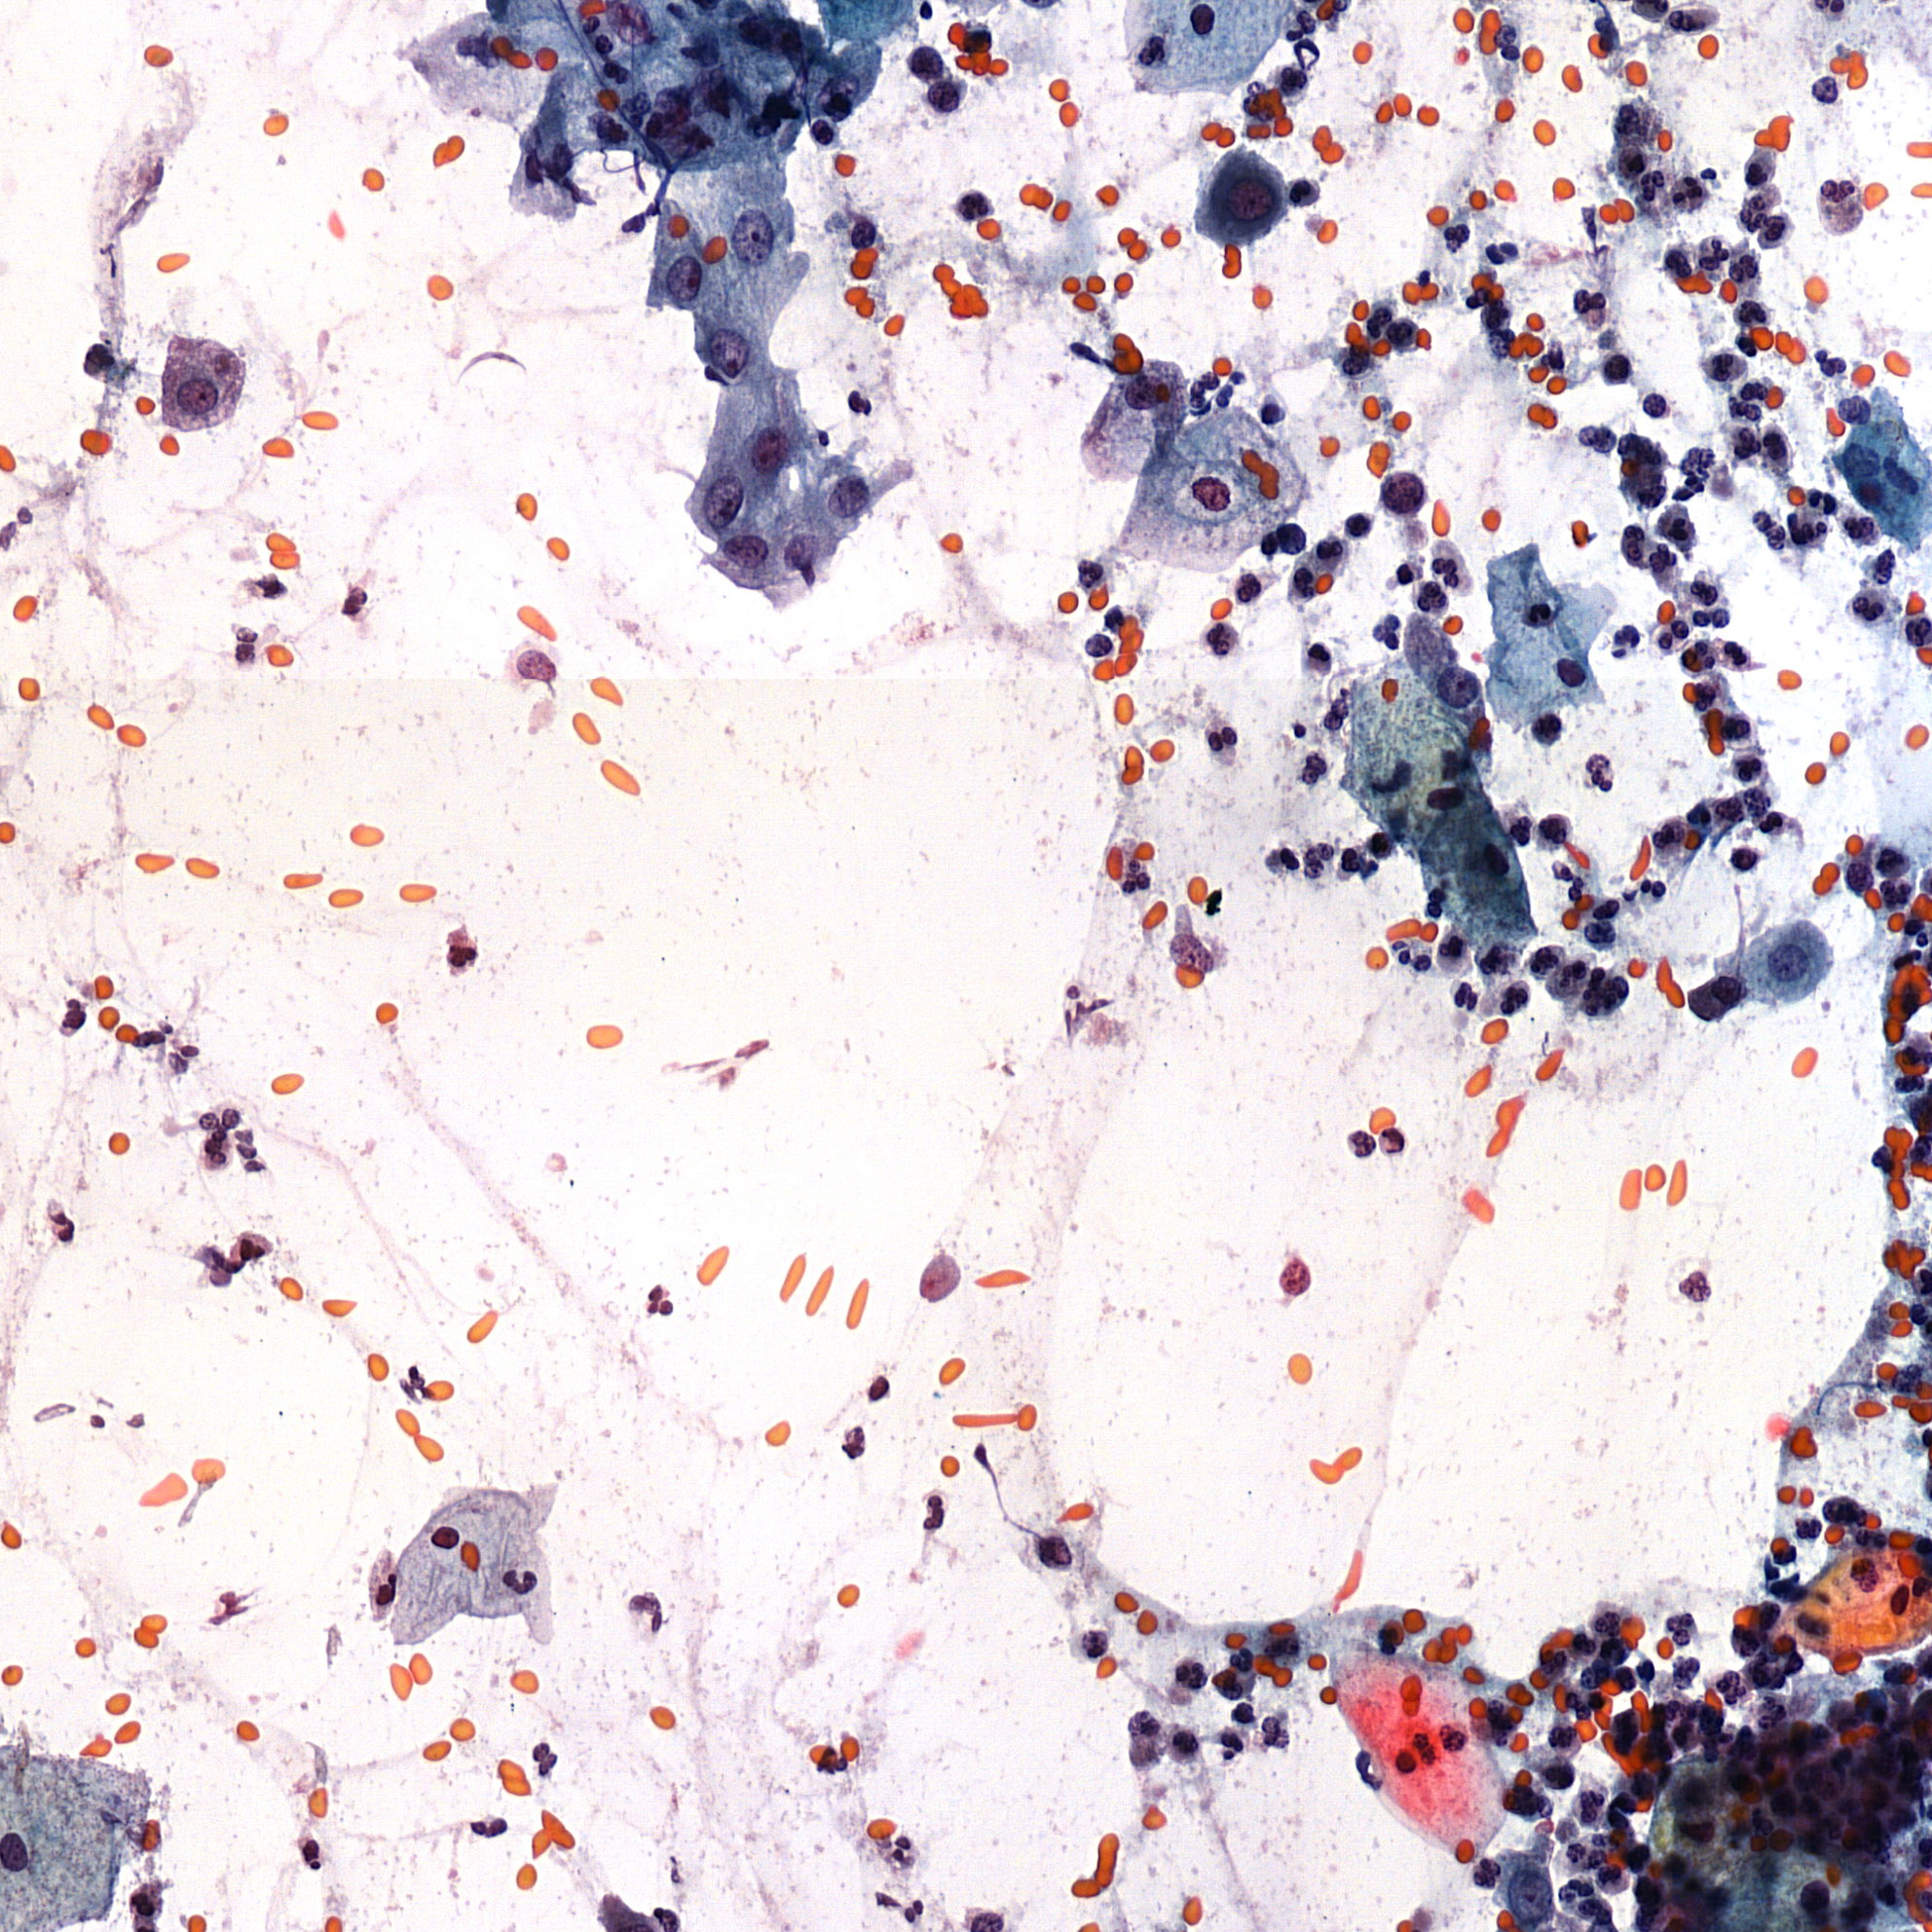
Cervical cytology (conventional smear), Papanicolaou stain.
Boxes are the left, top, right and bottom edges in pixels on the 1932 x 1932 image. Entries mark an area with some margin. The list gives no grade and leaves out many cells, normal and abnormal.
No epithelial abnormality (NILM): left=1704, top=1453, right=1932, bottom=1749
Not suitable for evaluation: left=729, top=0, right=1003, bottom=137